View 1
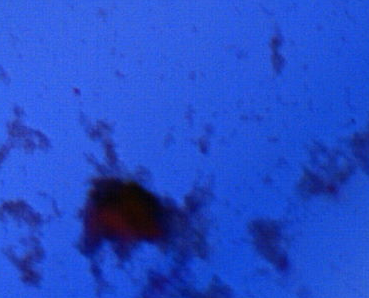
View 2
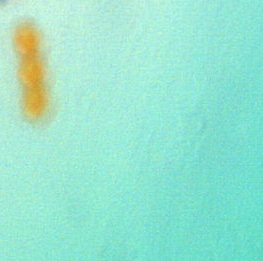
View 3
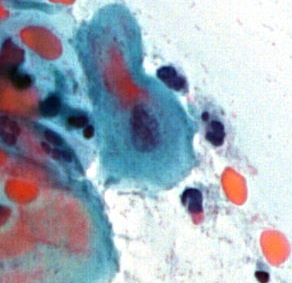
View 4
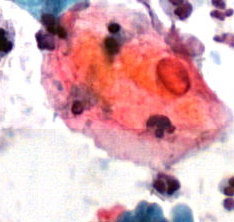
Cervical cytology (conventional smear), Papanicolaou stain.
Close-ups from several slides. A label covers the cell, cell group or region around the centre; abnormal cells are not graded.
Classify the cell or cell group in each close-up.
View 1: unsuitable for assessment
View 2: unsuitable for assessment
View 3: normal, NILM
View 4: normal, NILM